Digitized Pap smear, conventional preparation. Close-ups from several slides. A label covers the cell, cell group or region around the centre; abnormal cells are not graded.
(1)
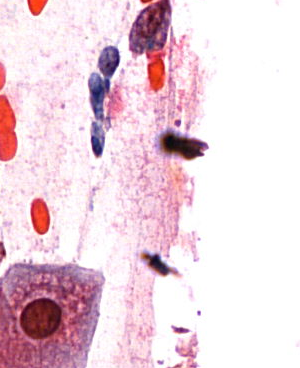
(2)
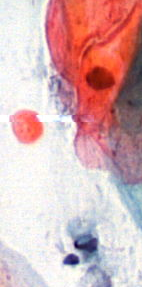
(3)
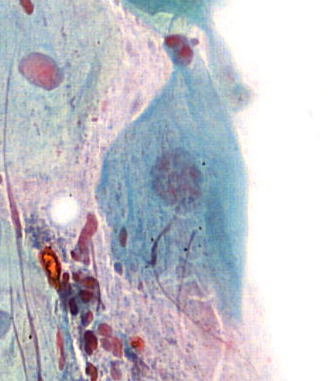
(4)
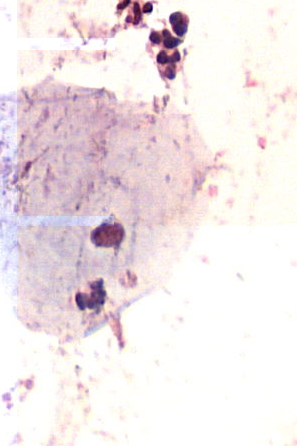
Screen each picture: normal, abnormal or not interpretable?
Image 1: normal, NILM
Image 2: unsuitable for assessment
Image 3: abnormal epithelial cells
Image 4: normal, NILM